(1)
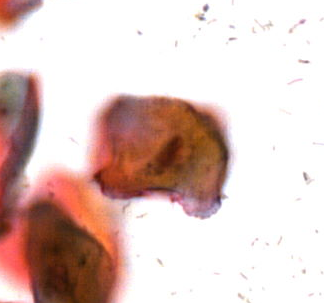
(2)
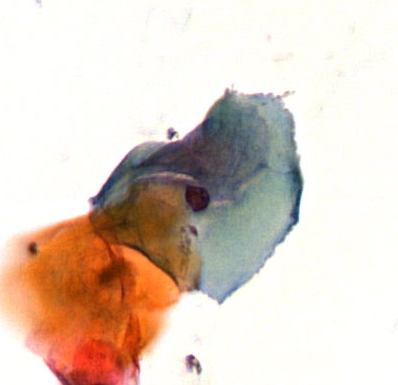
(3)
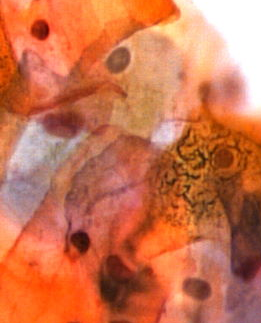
Cervical cytology (conventional smear), Papanicolaou stain.
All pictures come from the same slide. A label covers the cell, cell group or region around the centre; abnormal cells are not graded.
{"image_1": "not interpretable", "image_2": "normal cells (NILM)", "image_3": "normal cells (NILM)"}